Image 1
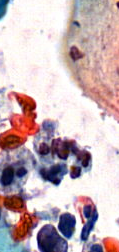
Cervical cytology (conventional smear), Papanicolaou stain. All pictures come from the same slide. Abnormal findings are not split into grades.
Interpretation: unsuitable for assessment.
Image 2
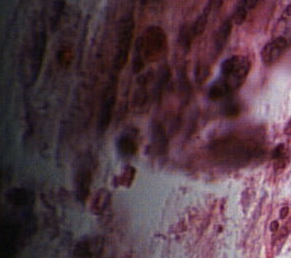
Interpretation: unsuitable for assessment.
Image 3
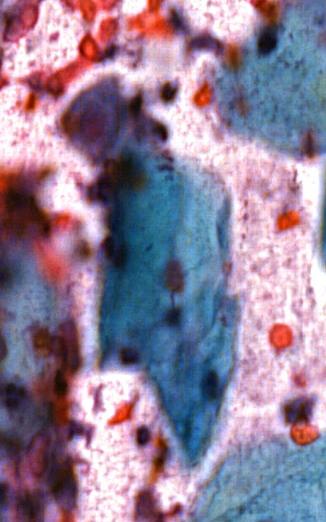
Interpretation: unsuitable for assessment.
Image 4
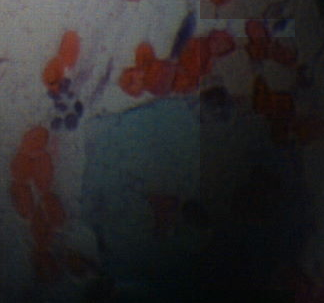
Interpretation: unsuitable for assessment.
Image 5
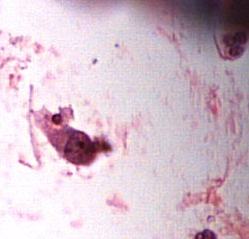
Seen here: unsuitable for assessment.